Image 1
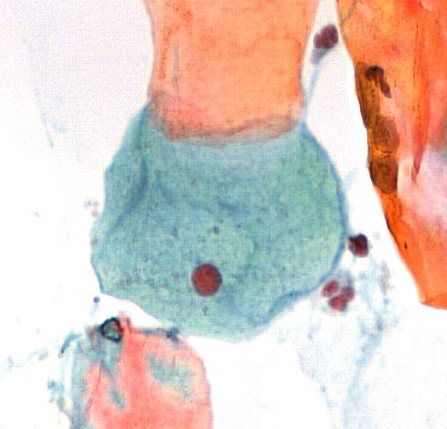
Digitized Pap smear, conventional preparation.
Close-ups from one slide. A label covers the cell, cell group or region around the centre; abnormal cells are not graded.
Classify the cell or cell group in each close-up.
Seen here: normal cells (NILM).
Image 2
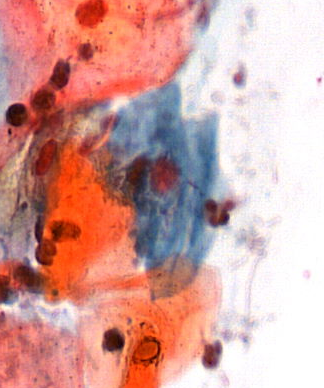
Normal cells (NILM).
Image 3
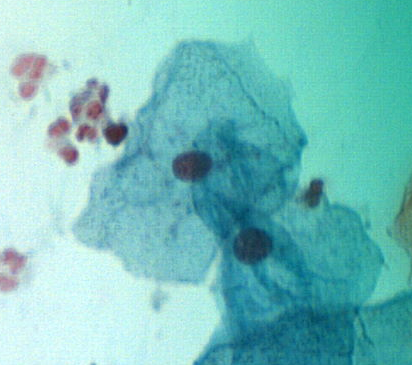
Classified as normal cells (NILM).
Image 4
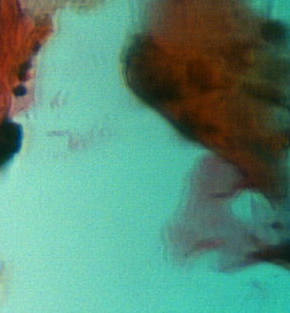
Seen here: not interpretable.